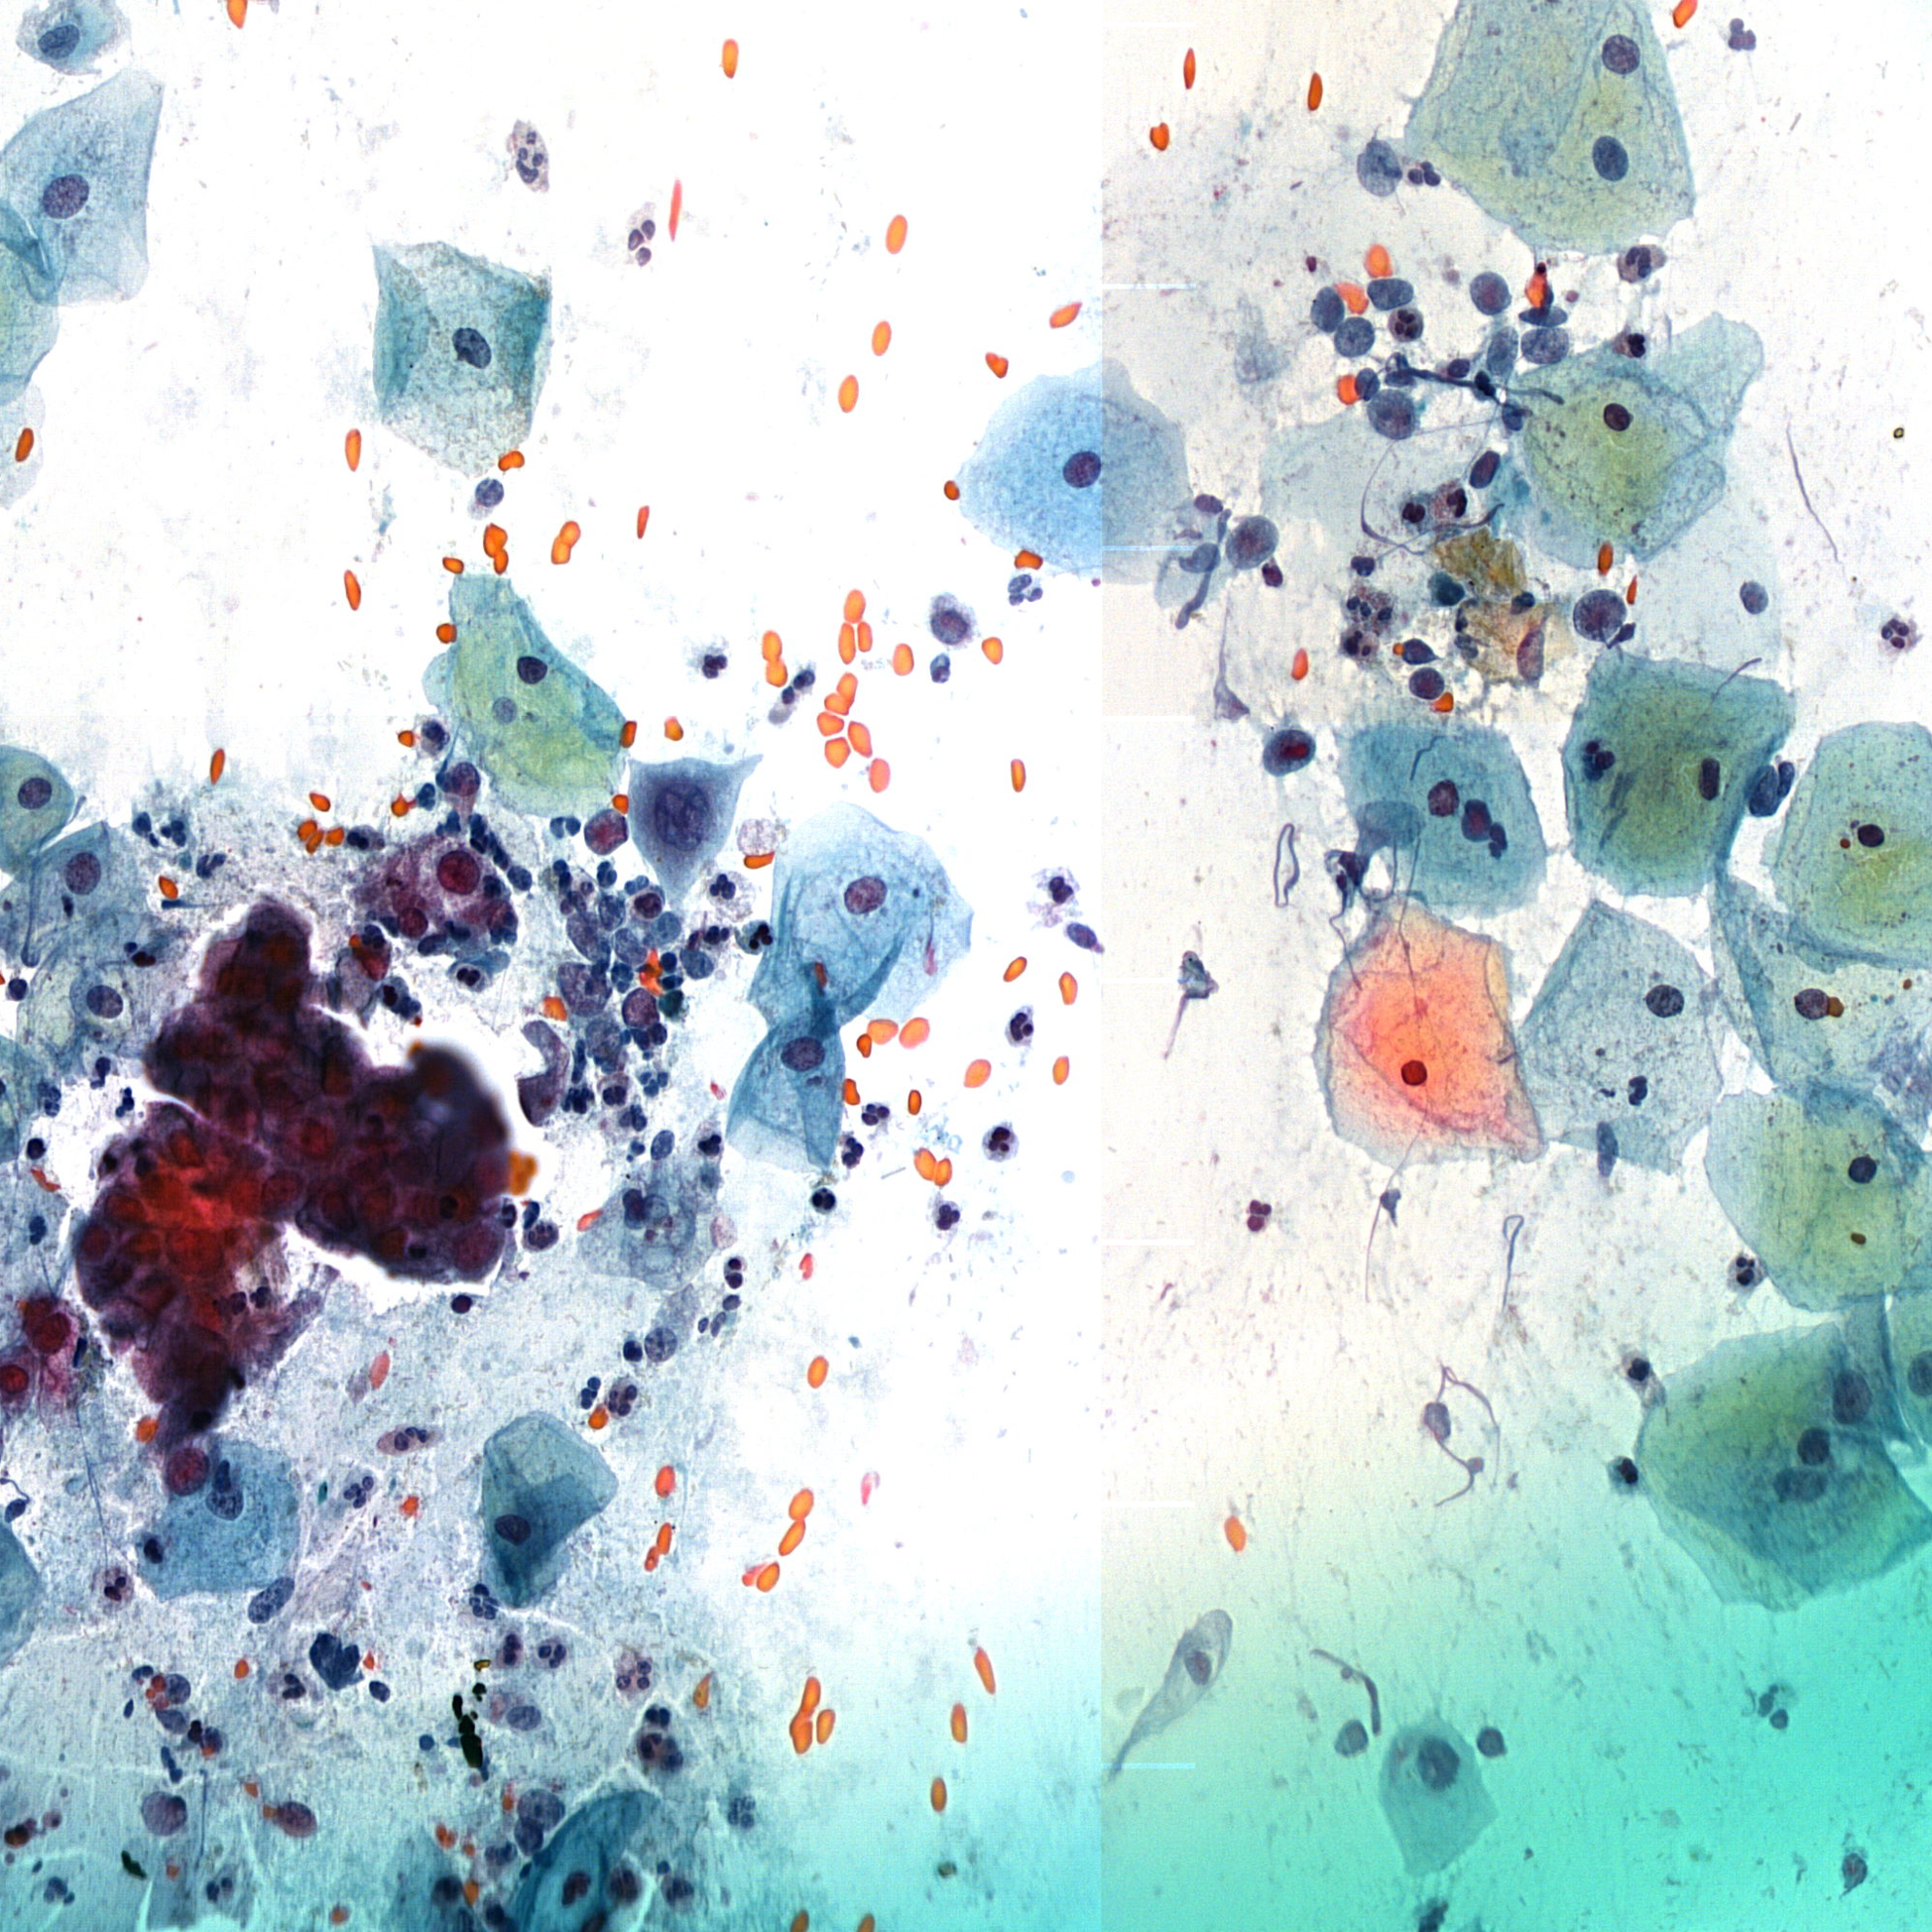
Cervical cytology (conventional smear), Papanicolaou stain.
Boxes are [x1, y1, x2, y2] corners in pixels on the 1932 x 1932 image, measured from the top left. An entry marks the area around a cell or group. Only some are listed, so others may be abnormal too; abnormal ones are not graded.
Normal, NILM at [0, 0, 209, 155]
Normal, NILM at [30, 995, 393, 1360]